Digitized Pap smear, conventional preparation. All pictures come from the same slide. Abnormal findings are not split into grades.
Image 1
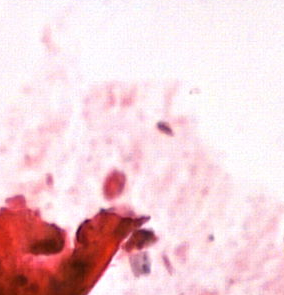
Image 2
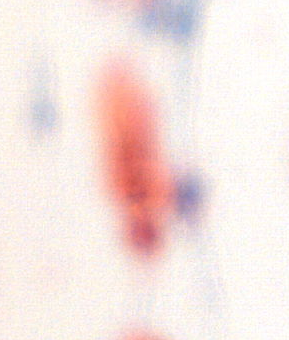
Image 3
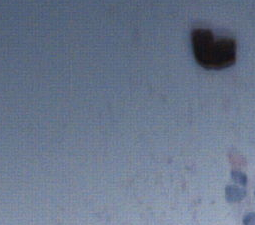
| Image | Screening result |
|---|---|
| 1 | unsuitable for assessment |
| 2 | unsuitable for assessment |
| 3 | unsuitable for assessment |